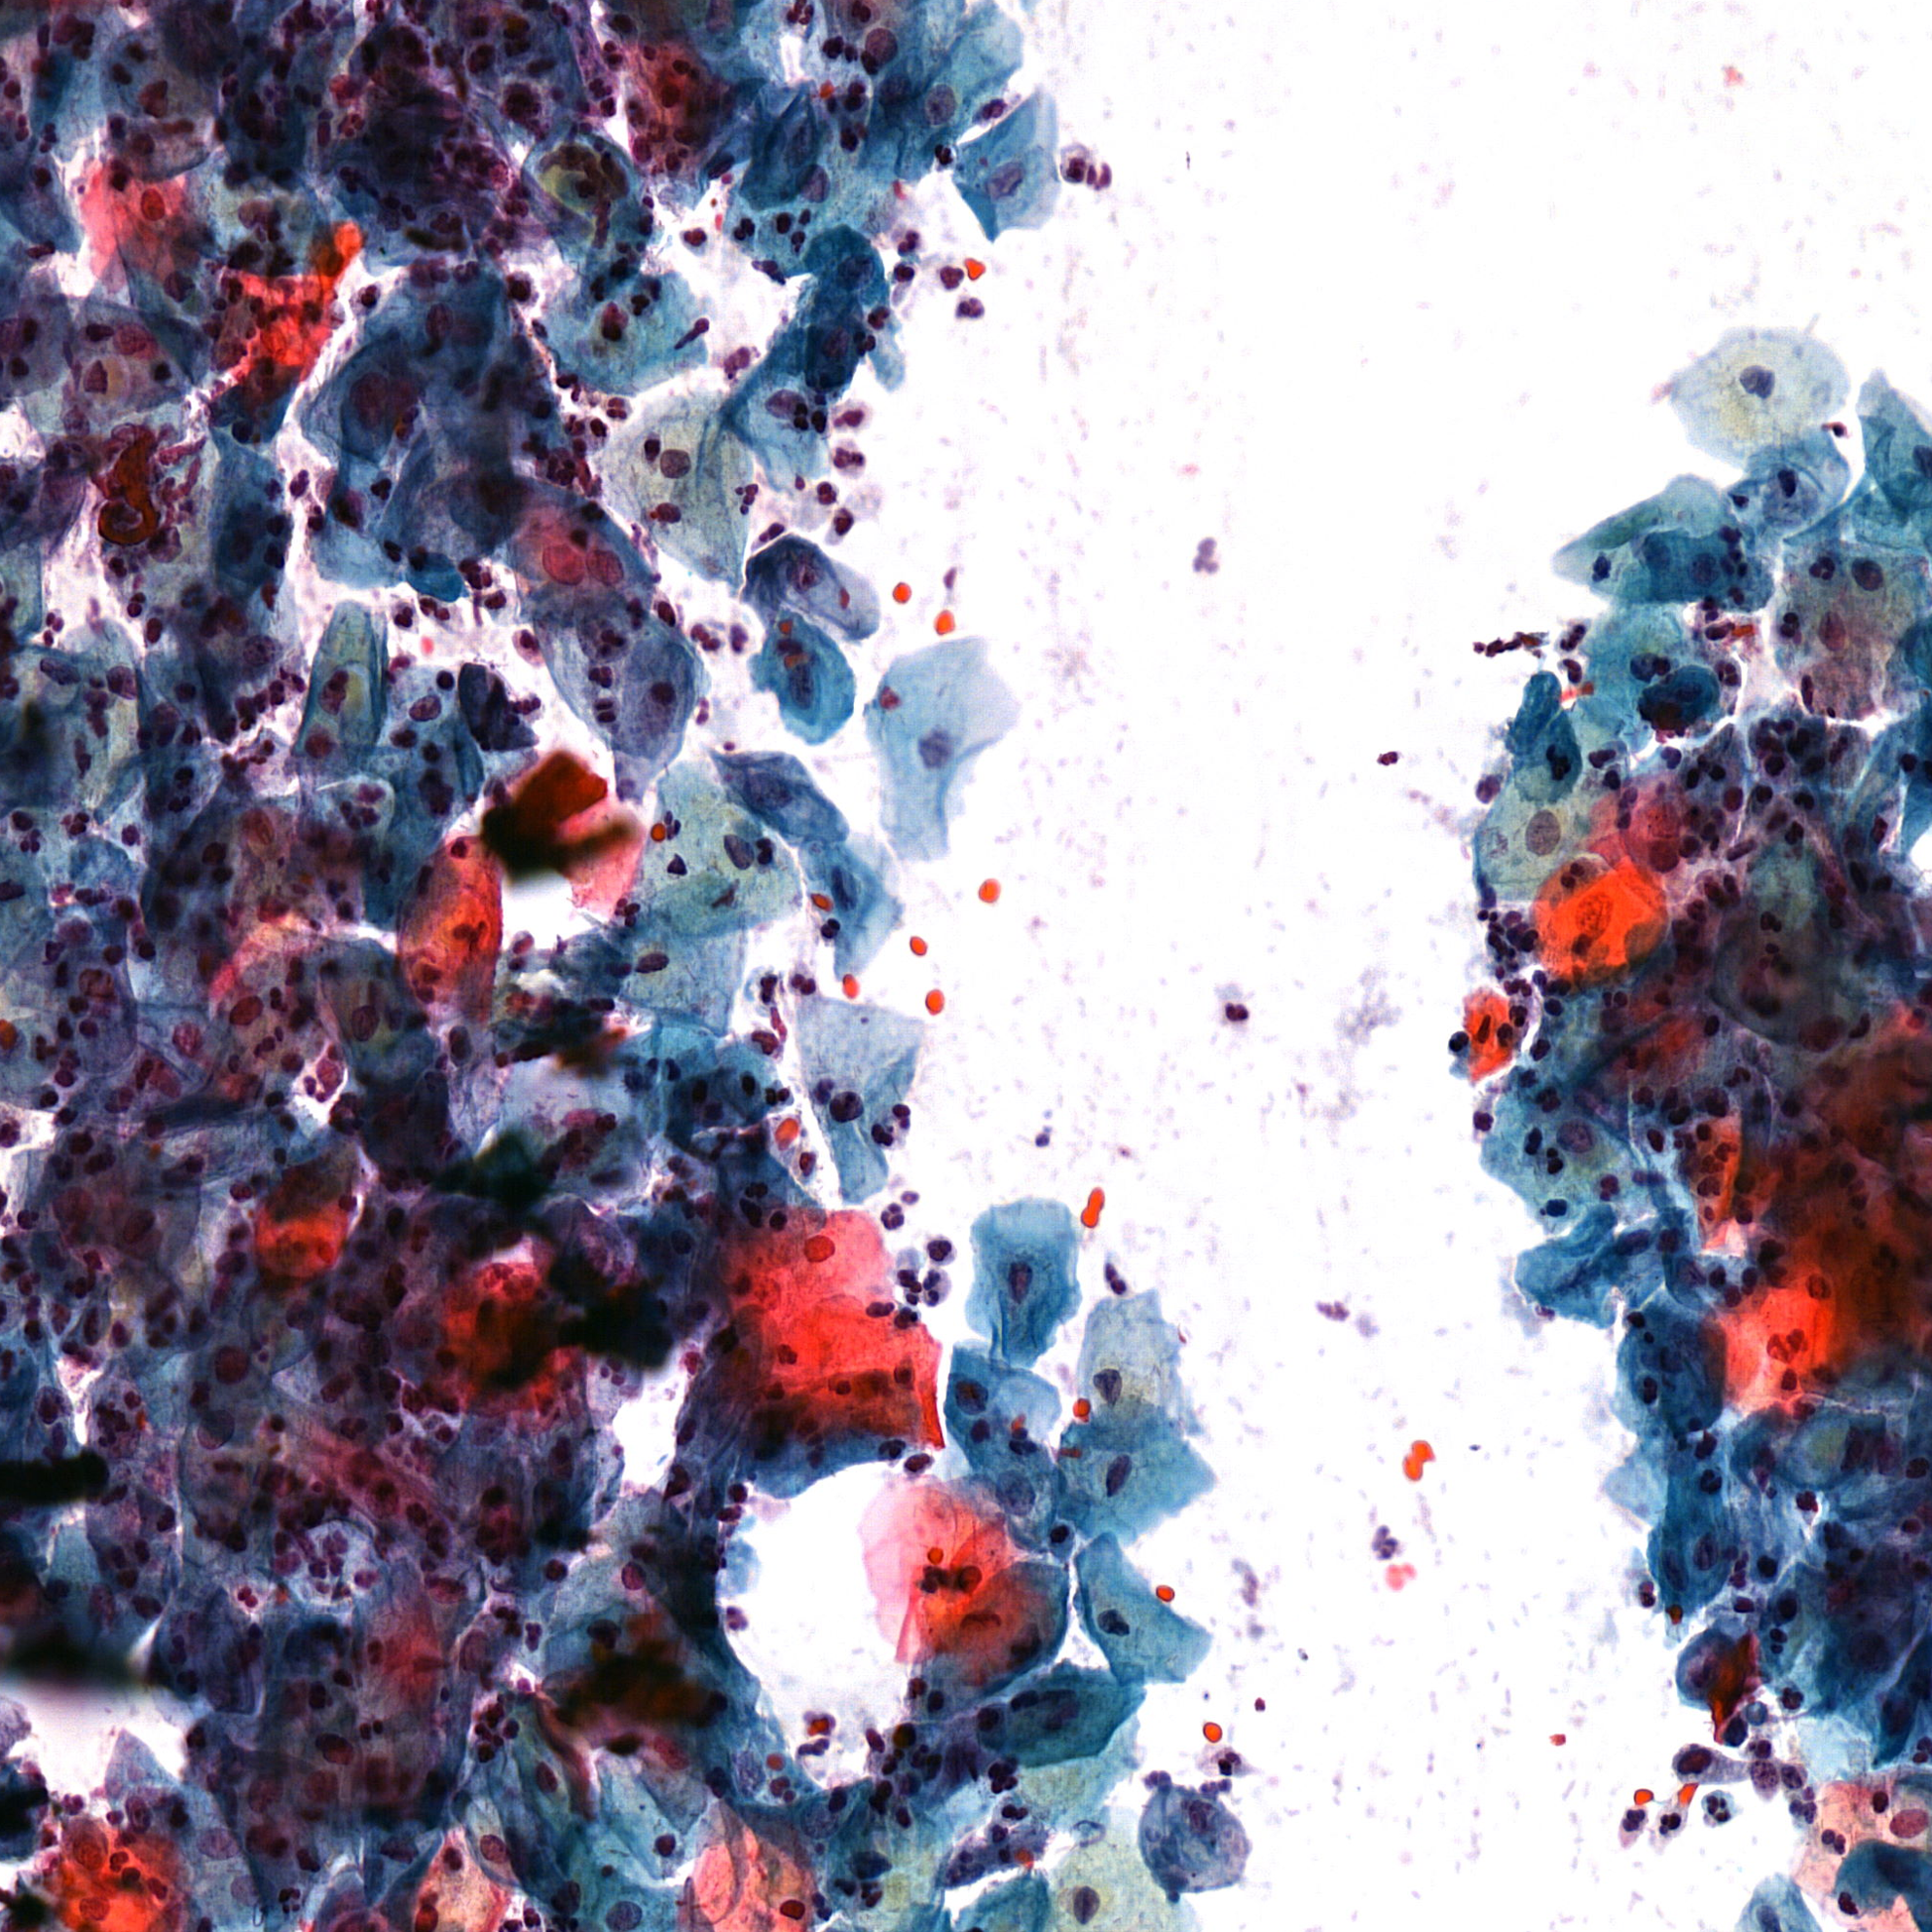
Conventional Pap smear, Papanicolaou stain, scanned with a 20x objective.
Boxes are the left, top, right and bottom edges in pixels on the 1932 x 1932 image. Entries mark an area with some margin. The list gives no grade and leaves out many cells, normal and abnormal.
Abnormal epithelial cells: left=868, top=13, right=1150, bottom=318; left=339, top=601, right=555, bottom=809